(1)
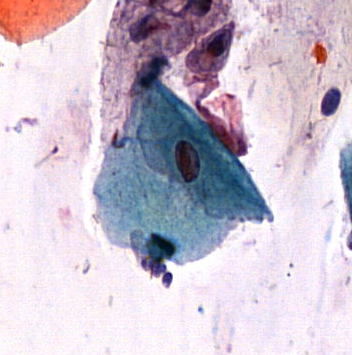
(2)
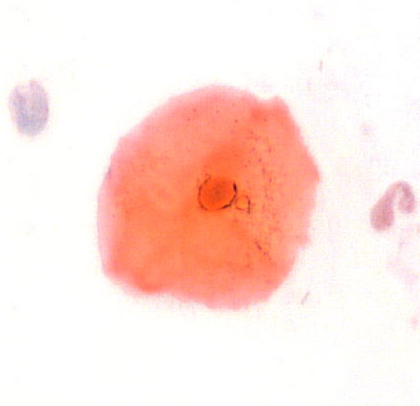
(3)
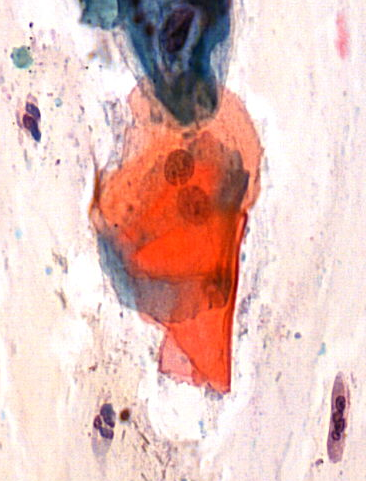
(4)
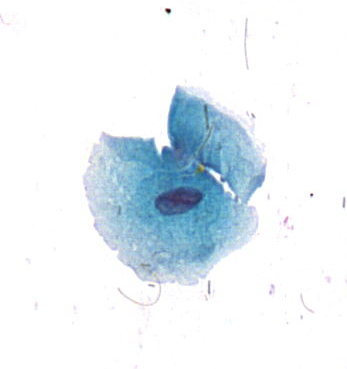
Cervical cytology (conventional smear), Papanicolaou stain.
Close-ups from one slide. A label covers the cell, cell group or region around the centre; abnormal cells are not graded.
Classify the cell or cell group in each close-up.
Image 1: normal, NILM
Image 2: normal, NILM
Image 3: normal, NILM
Image 4: normal, NILM